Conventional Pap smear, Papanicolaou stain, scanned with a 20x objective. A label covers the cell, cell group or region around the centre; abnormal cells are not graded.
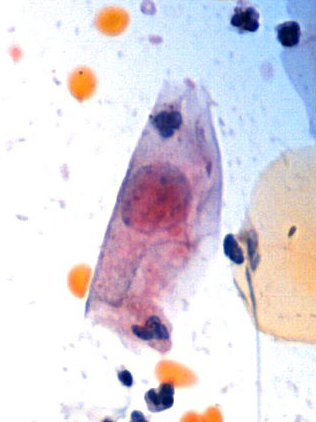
Seen here: abnormal cells (epithelial cell abnormality).